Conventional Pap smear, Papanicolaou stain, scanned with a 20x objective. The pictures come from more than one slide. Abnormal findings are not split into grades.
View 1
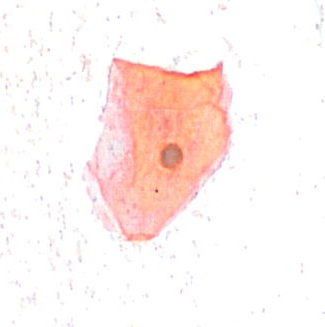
{"screening_result": "normal cells (NILM)"}
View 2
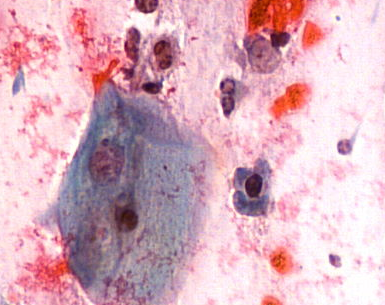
{"screening_result": "normal cells (NILM)"}
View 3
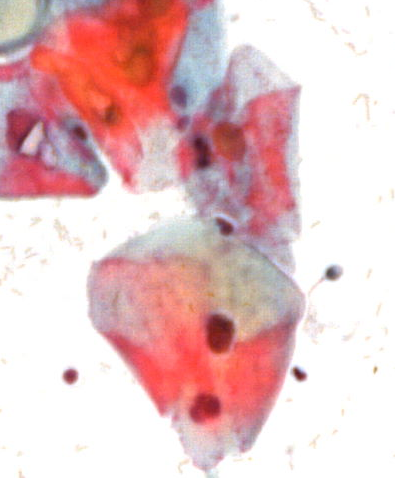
{"screening_result": "not interpretable"}
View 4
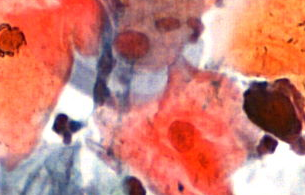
{"screening_result": "normal cells (NILM)"}